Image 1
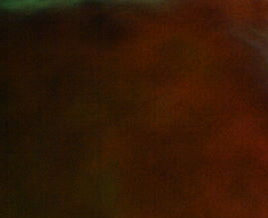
Papanicolaou-stained cervical smear.
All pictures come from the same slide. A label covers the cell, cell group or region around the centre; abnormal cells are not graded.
Screening result: unsuitable for assessment
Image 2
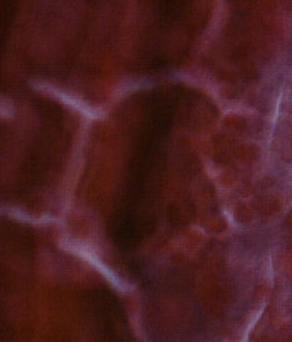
Screening result: unsuitable for assessment
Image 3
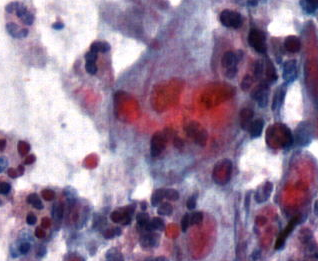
Screening result: unsuitable for assessment